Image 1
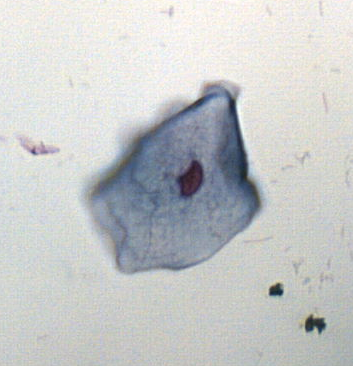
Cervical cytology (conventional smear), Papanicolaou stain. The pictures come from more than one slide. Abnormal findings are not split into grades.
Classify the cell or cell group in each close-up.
Read as normal cells (NILM).
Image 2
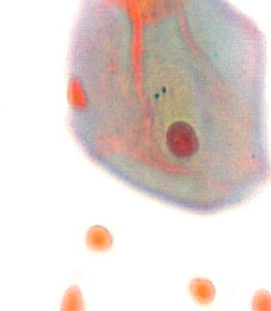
Normal cells (NILM).
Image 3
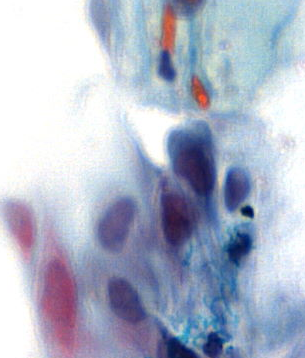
Interpretation: epithelial cell abnormality.
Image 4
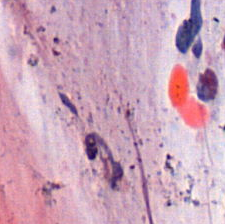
Read as not interpretable.
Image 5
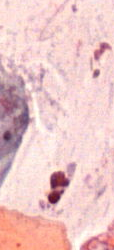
Classified as not interpretable.
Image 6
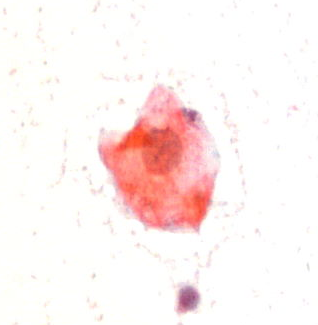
Classified as normal cells (NILM).